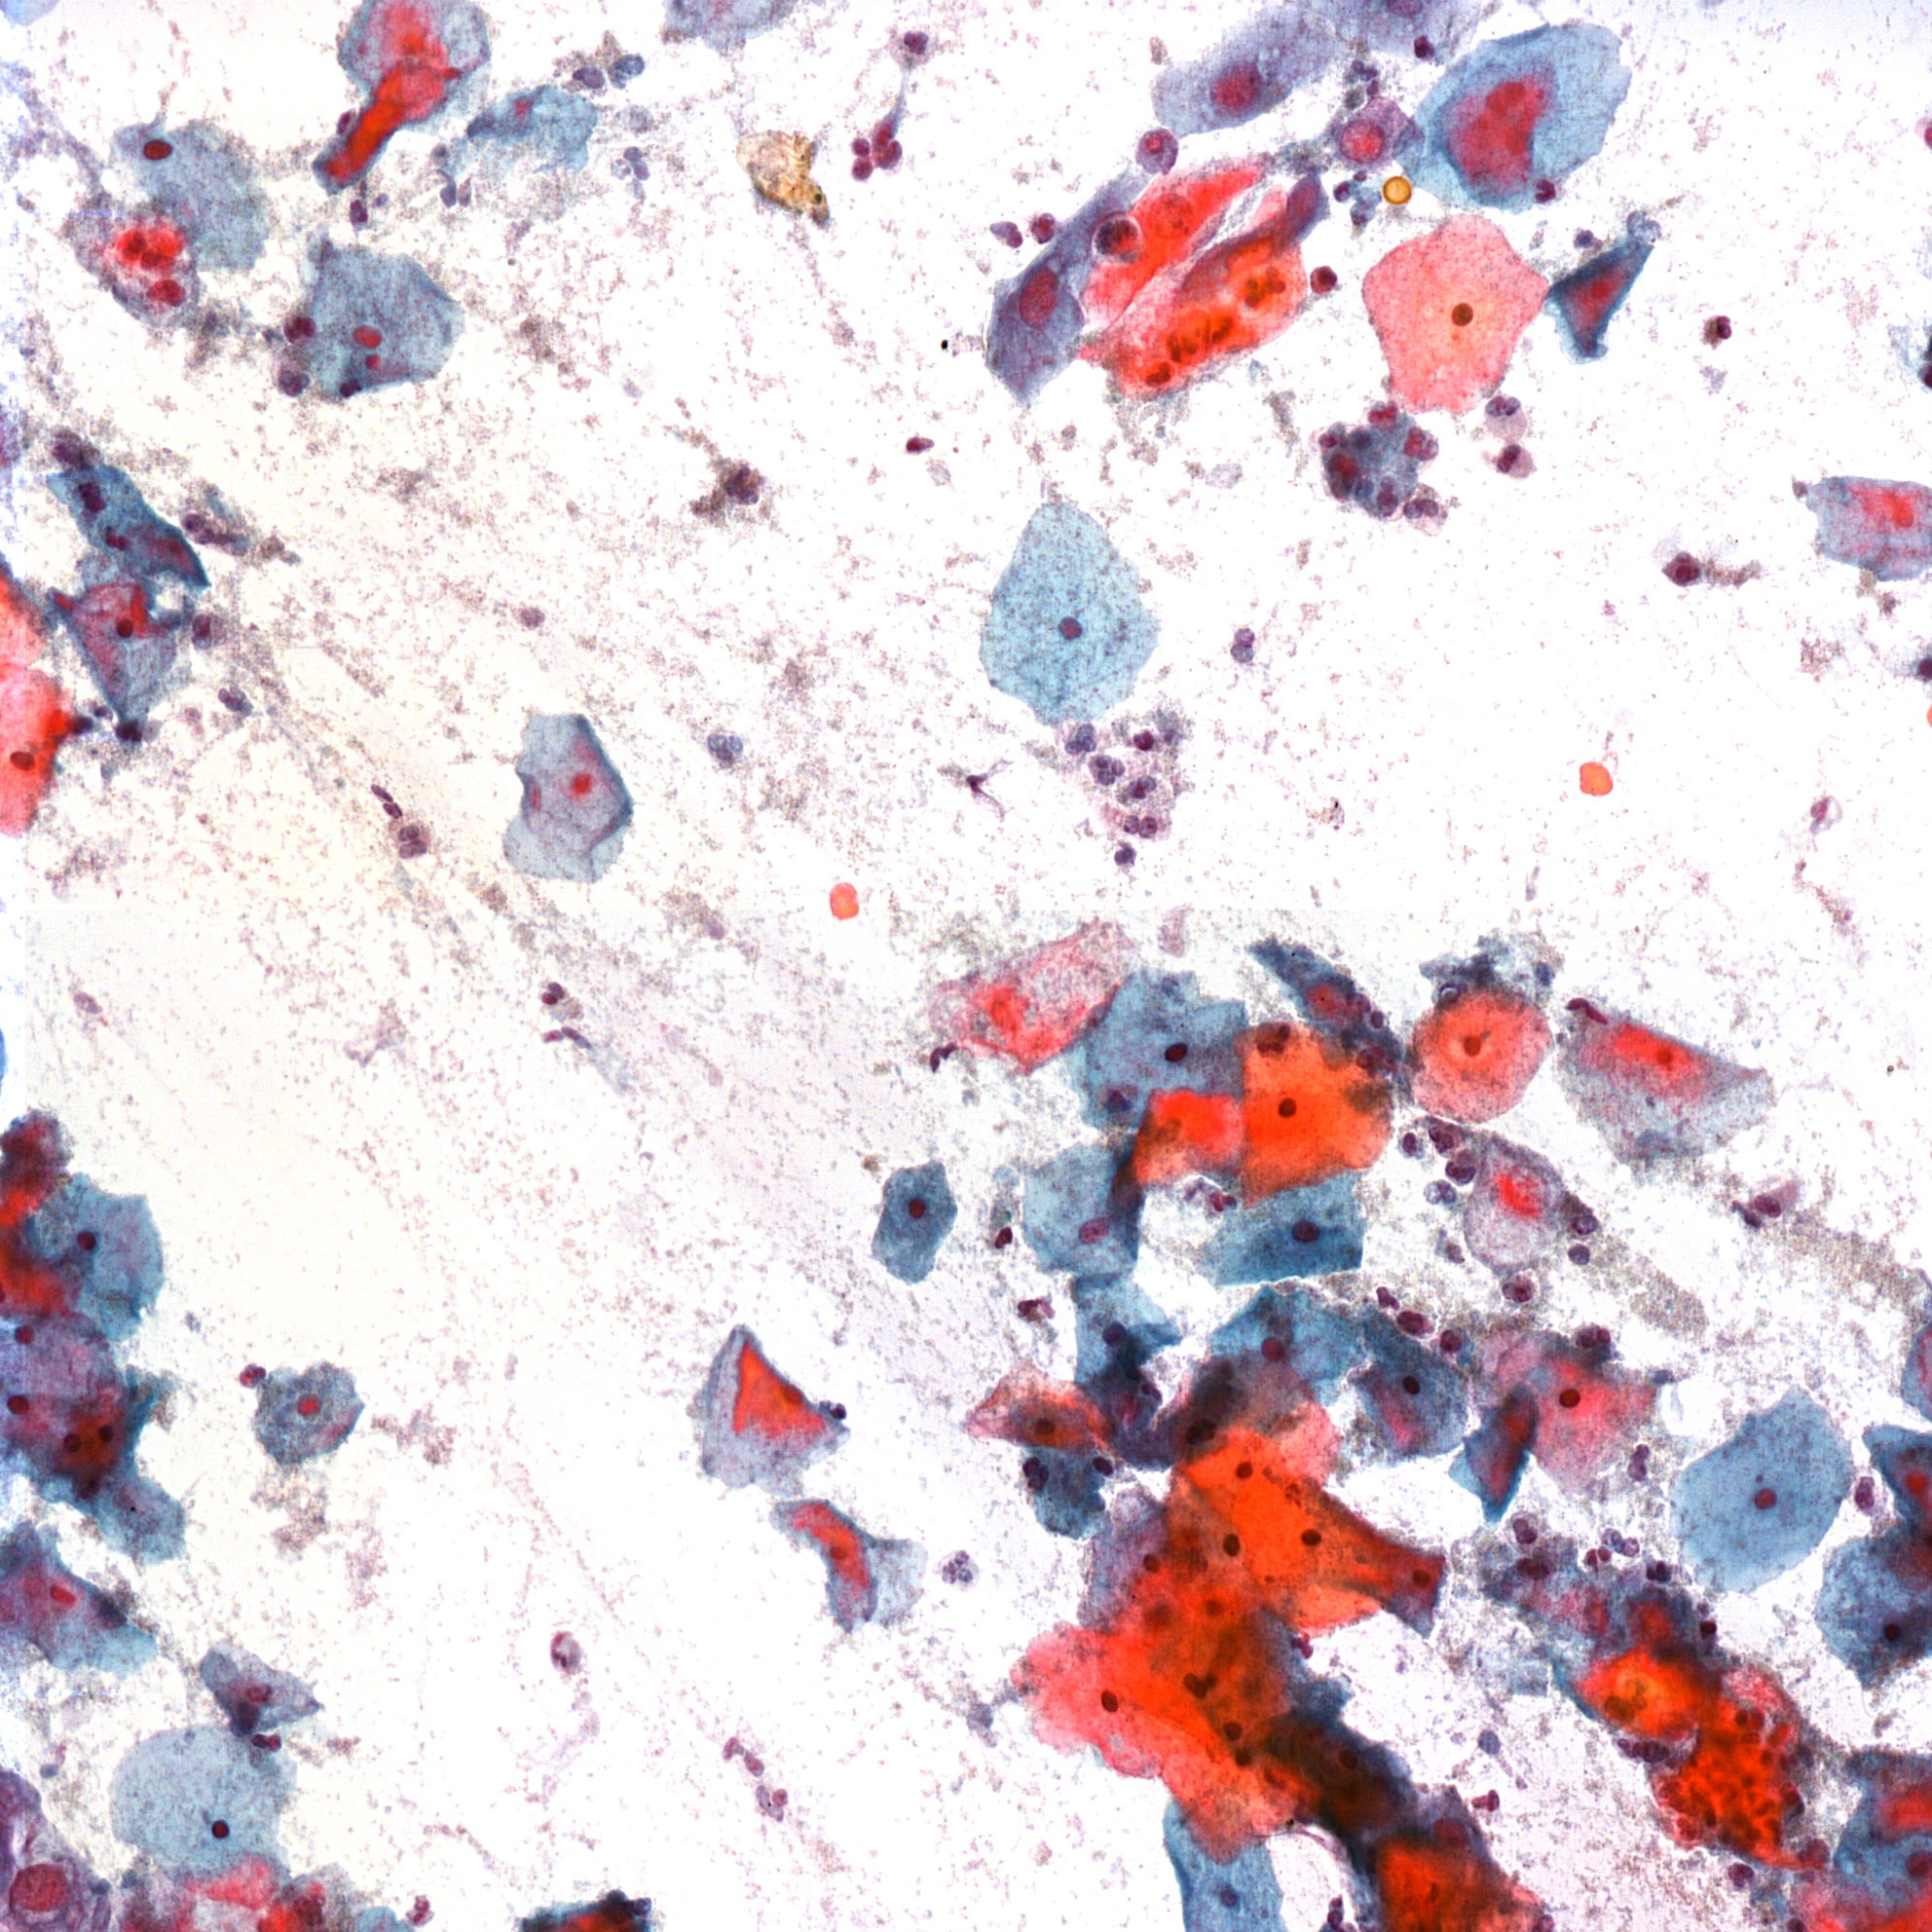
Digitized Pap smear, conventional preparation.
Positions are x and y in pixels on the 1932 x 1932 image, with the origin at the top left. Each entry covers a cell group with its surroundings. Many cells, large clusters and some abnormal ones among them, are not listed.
- x=19, y=5: not interpretable
- x=411, y=52: not interpretable
- x=1545, y=66: normal, NILM
- x=189, y=216: normal, NILM
- x=1450, y=313: normal, NILM
- x=369, y=316: normal, NILM
- x=106, y=518: normal, NILM
- x=1064, y=614: normal, NILM
- x=42, y=686: normal, NILM
- x=921, y=1225: normal, NILM
- x=317, y=1417: normal, NILM
- x=1757, y=1497: normal, NILM
- x=1444, y=1887: not interpretable
- x=1232, y=1893: not interpretable
- x=1923, y=1918: not interpretable